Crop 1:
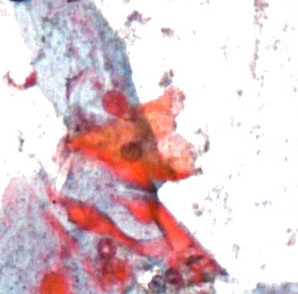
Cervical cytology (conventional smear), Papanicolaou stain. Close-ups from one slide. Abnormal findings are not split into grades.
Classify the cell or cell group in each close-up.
No epithelial abnormality (NILM).
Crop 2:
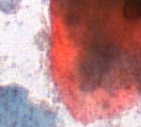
Read as not suitable for evaluation.
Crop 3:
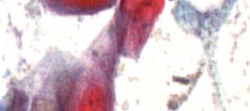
Interpretation: not suitable for evaluation.
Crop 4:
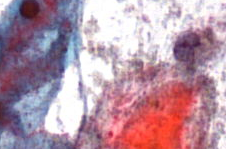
Not suitable for evaluation.